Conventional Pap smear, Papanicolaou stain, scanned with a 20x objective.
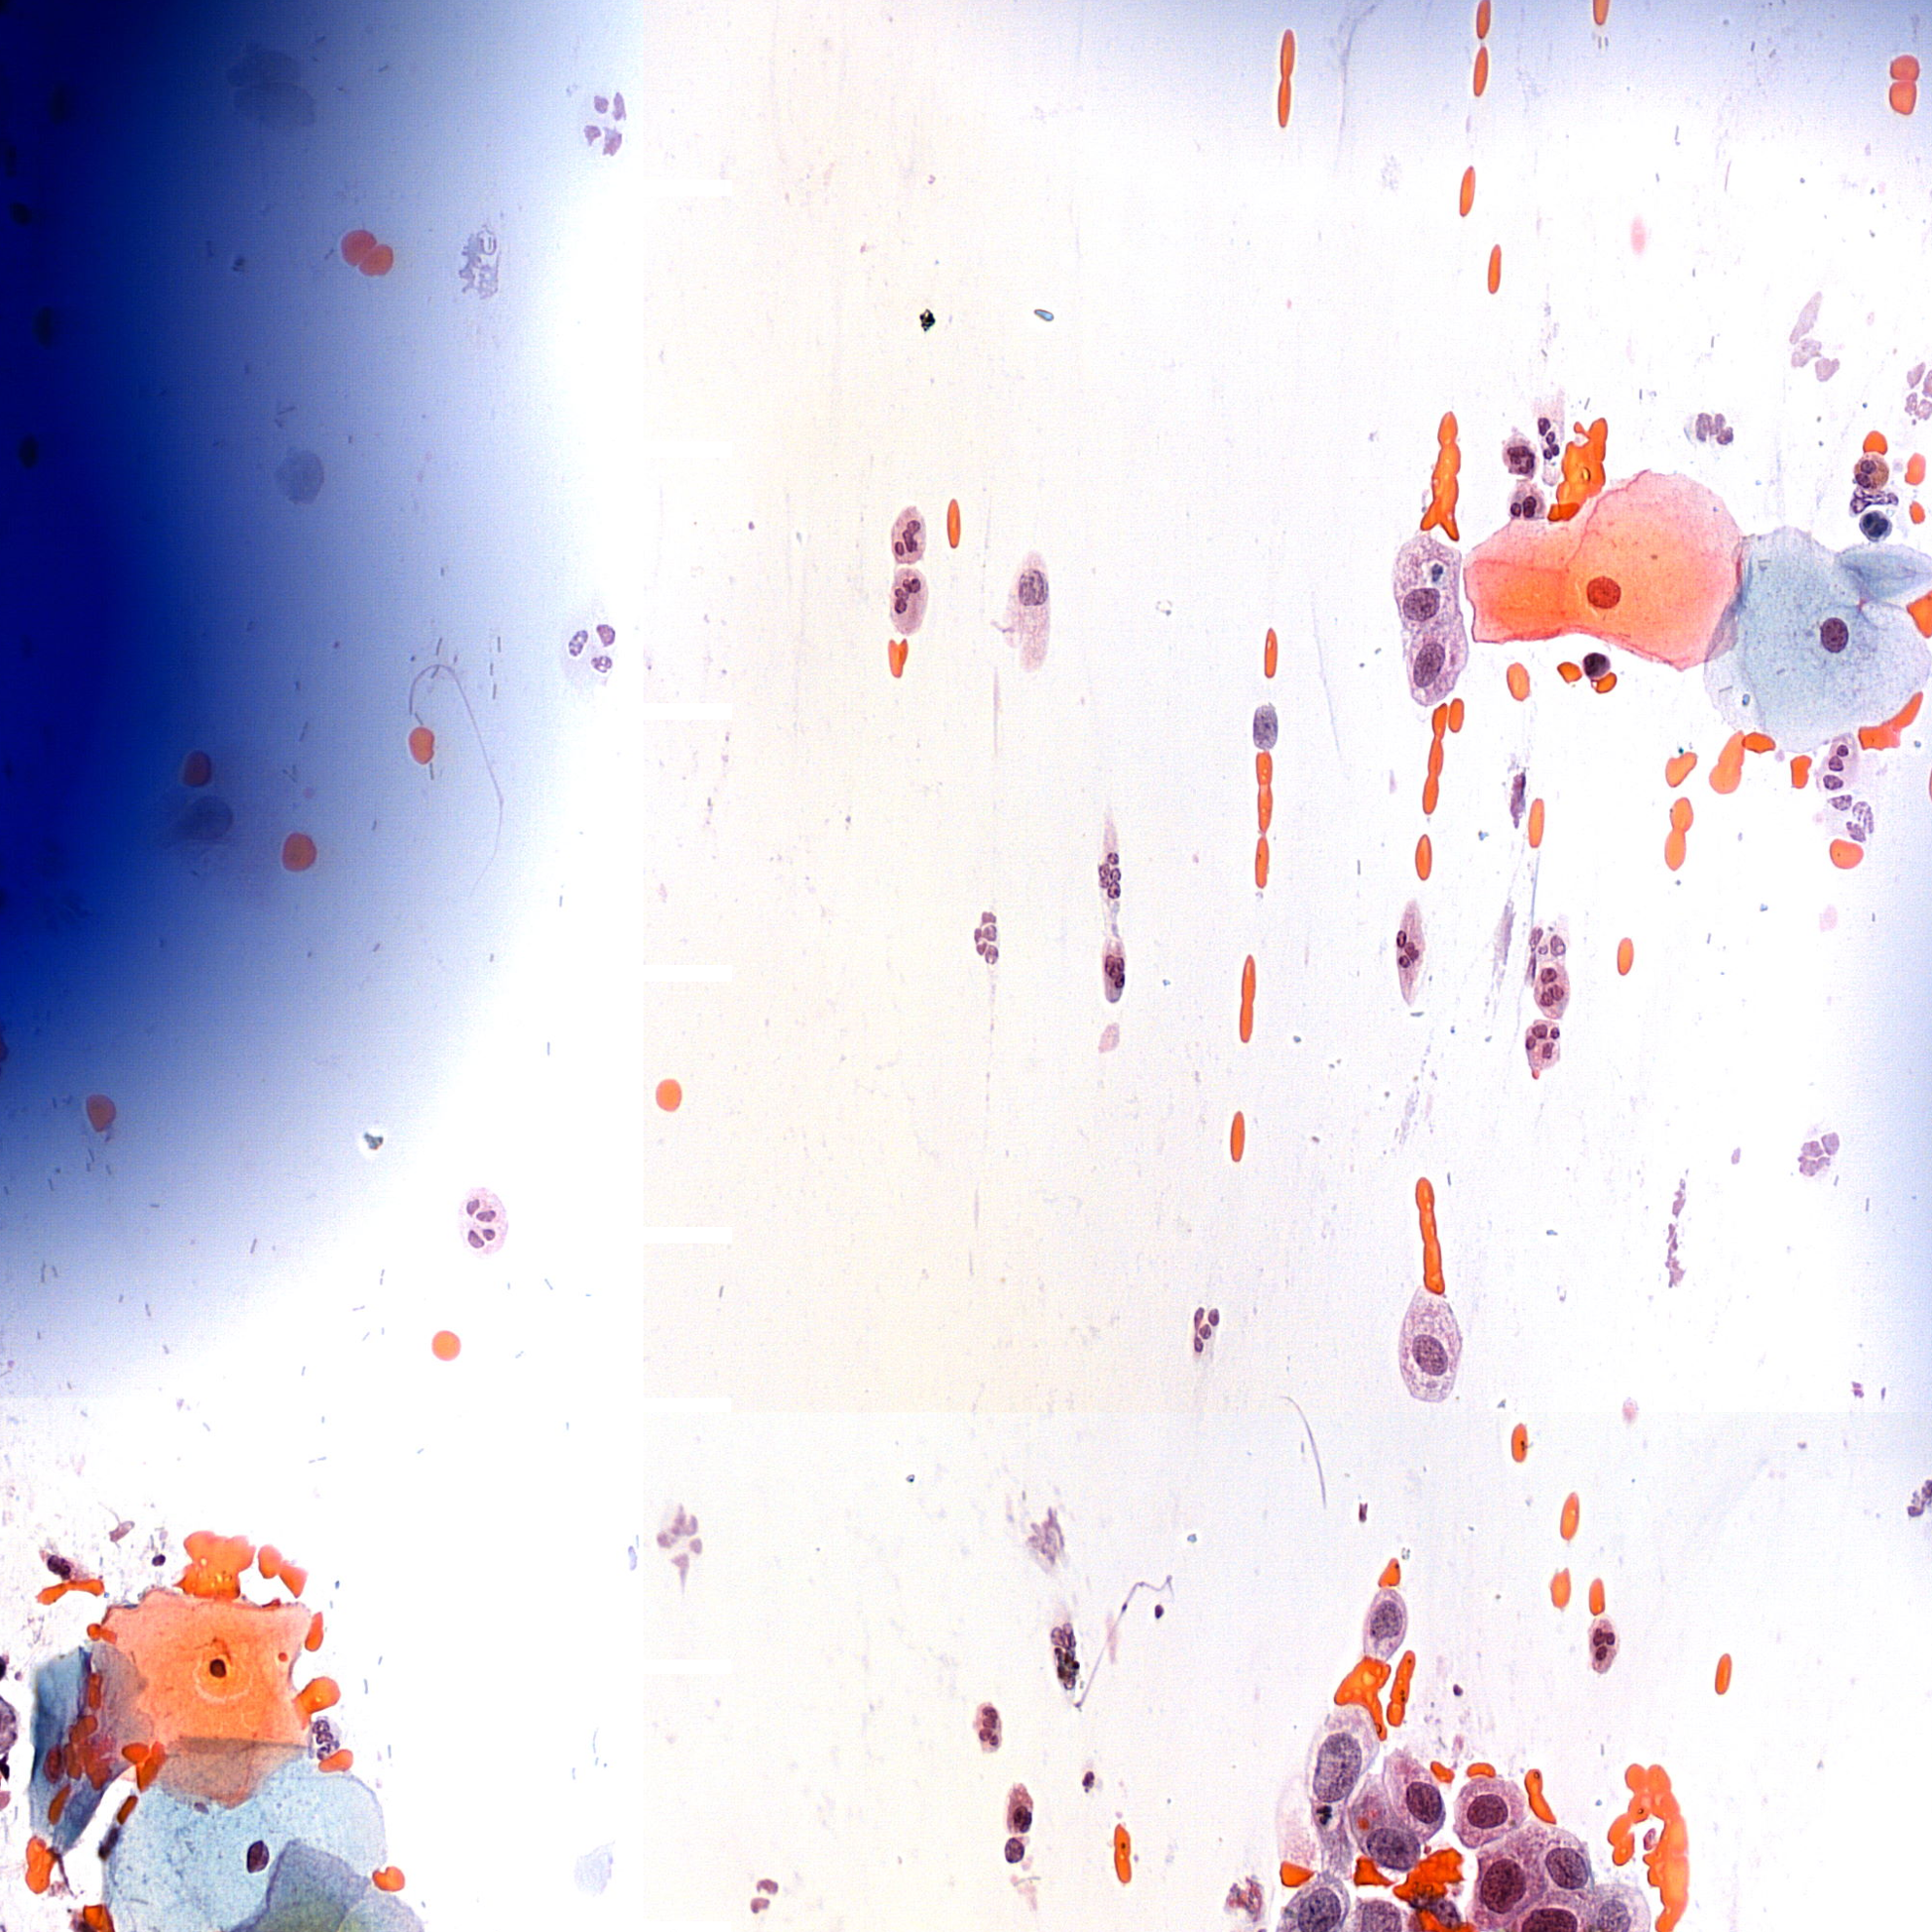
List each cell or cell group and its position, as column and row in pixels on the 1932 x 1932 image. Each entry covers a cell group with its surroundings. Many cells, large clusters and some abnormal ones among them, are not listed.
1. Normal cells (NILM): column 1757, row 634
2. Not interpretable: column 112, row 1293
3. Normal cells (NILM): column 81, row 1731
4. Normal cells (NILM): column 258, row 1814
5. Epithelial cell abnormality: column 1554, row 1894